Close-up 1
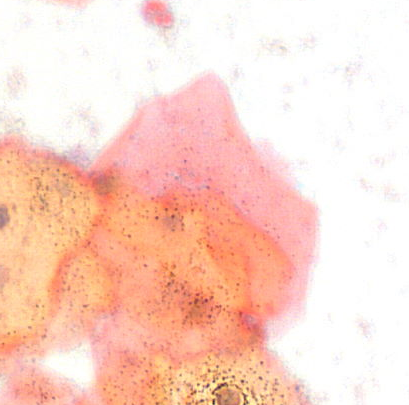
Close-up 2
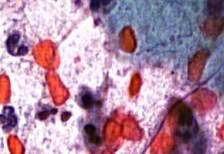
Digitized Pap smear, conventional preparation.
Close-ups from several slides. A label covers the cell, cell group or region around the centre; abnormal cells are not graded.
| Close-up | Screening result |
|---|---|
| 1 | not interpretable |
| 2 | not interpretable |